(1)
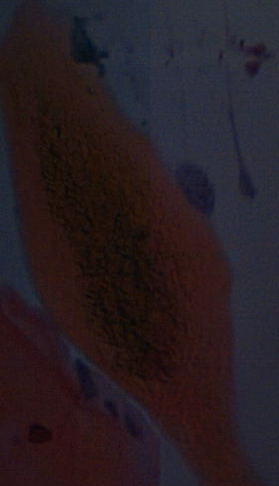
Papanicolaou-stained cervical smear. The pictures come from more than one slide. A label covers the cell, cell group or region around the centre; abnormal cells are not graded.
Seen here: not interpretable.
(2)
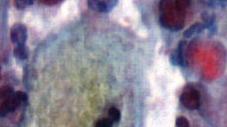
Seen here: not interpretable.
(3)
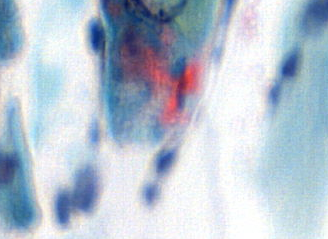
Not interpretable.
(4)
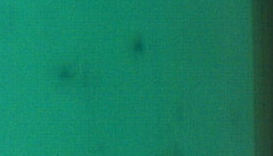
Interpretation: not interpretable.
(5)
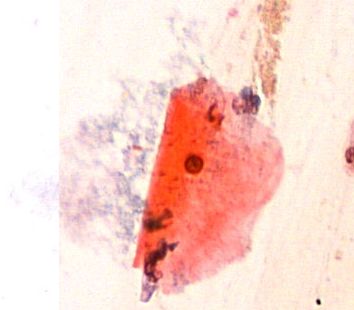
Interpretation: no epithelial abnormality (NILM).
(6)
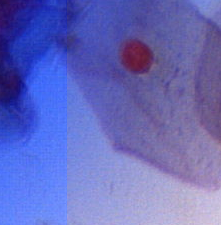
Not interpretable.
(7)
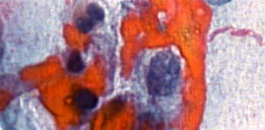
Abnormal epithelial cells.
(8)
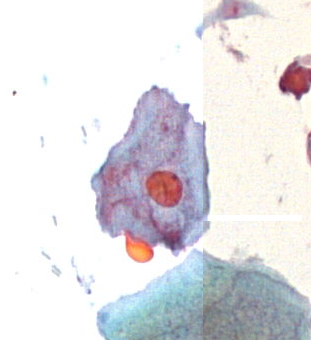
Seen here: no epithelial abnormality (NILM).